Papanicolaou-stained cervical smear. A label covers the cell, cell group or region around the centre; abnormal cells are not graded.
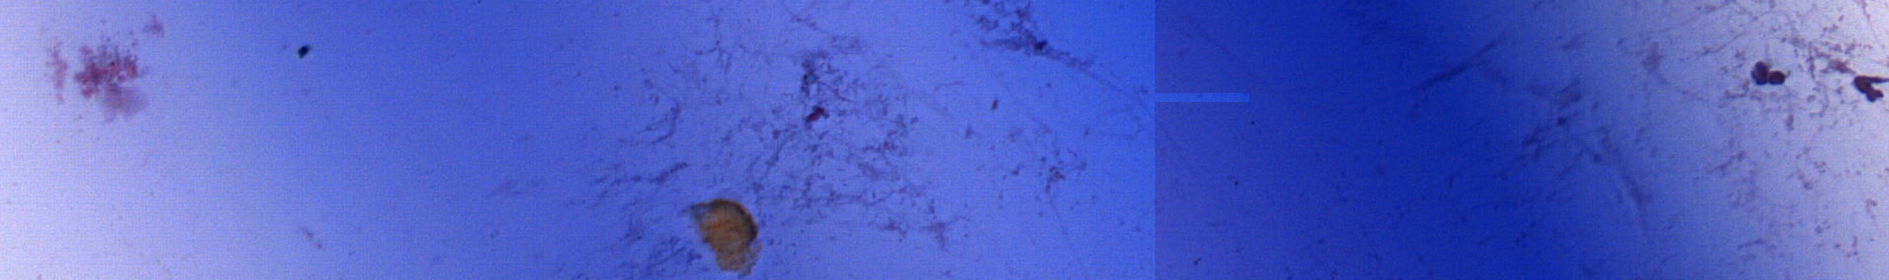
{"screening_result": "not interpretable"}